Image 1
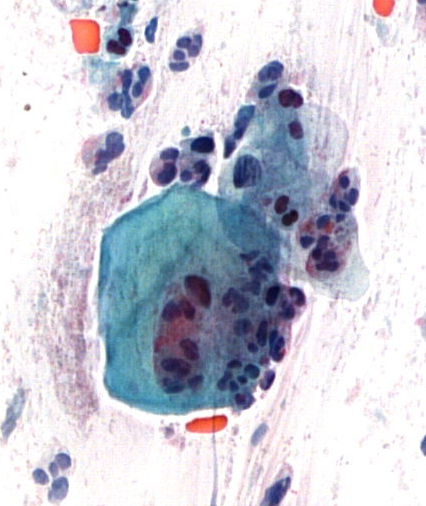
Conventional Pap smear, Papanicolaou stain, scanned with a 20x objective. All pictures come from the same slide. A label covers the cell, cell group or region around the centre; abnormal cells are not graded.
Read as abnormal epithelial cells.
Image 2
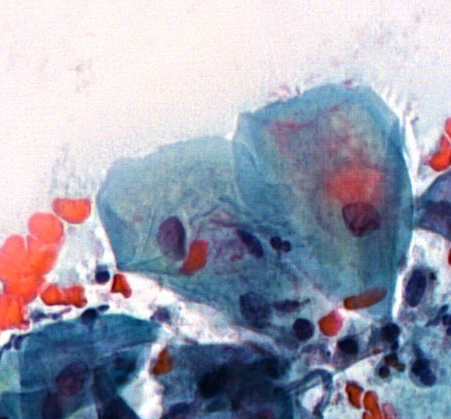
Read as normal cells (NILM).
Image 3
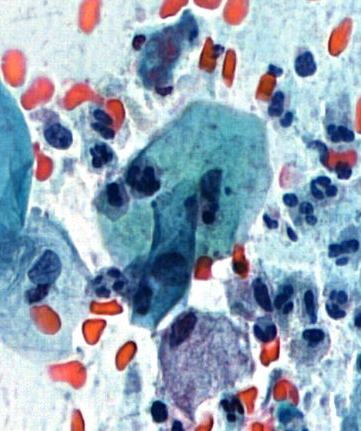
Interpretation: normal cells (NILM).
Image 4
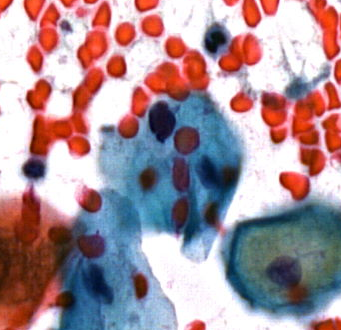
Classified as normal cells (NILM).
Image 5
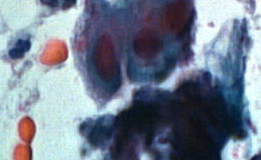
Abnormal epithelial cells.